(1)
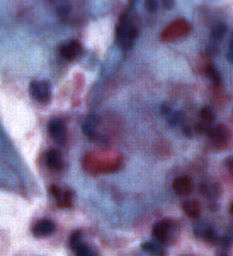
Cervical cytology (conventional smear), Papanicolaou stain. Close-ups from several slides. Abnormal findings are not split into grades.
Screening result: not suitable for evaluation
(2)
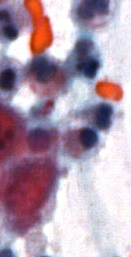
Screening result: abnormal cells (epithelial cell abnormality)
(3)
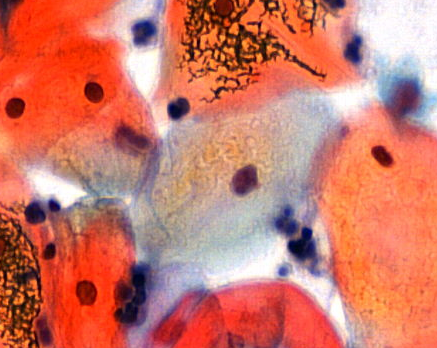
Screening result: negative for intraepithelial lesion or malignancy (NILM)
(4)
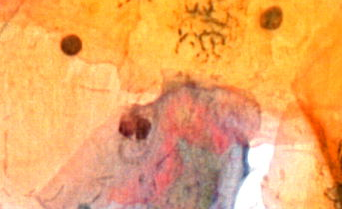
Screening result: negative for intraepithelial lesion or malignancy (NILM)
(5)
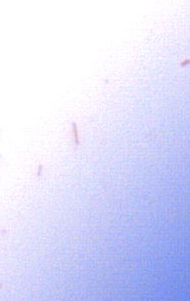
Screening result: not suitable for evaluation
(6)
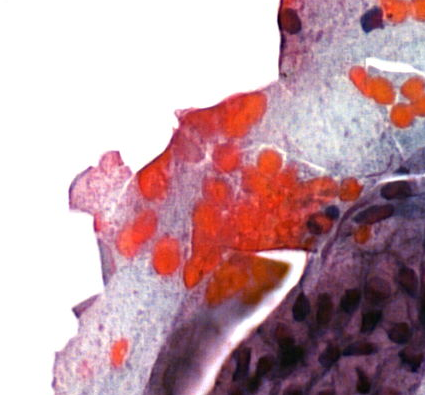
Screening result: negative for intraepithelial lesion or malignancy (NILM)